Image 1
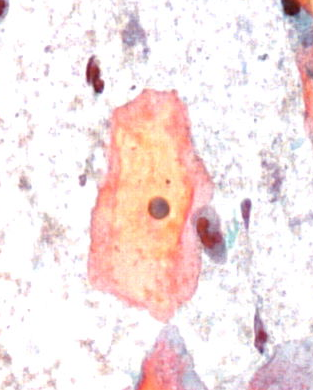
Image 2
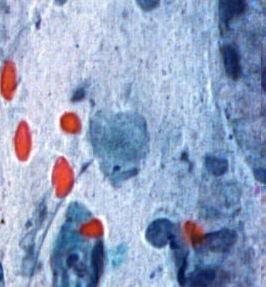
Cervical cytology (conventional smear), Papanicolaou stain.
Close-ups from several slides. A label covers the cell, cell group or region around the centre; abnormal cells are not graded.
Image 1: no epithelial abnormality (NILM)
Image 2: unsuitable for assessment